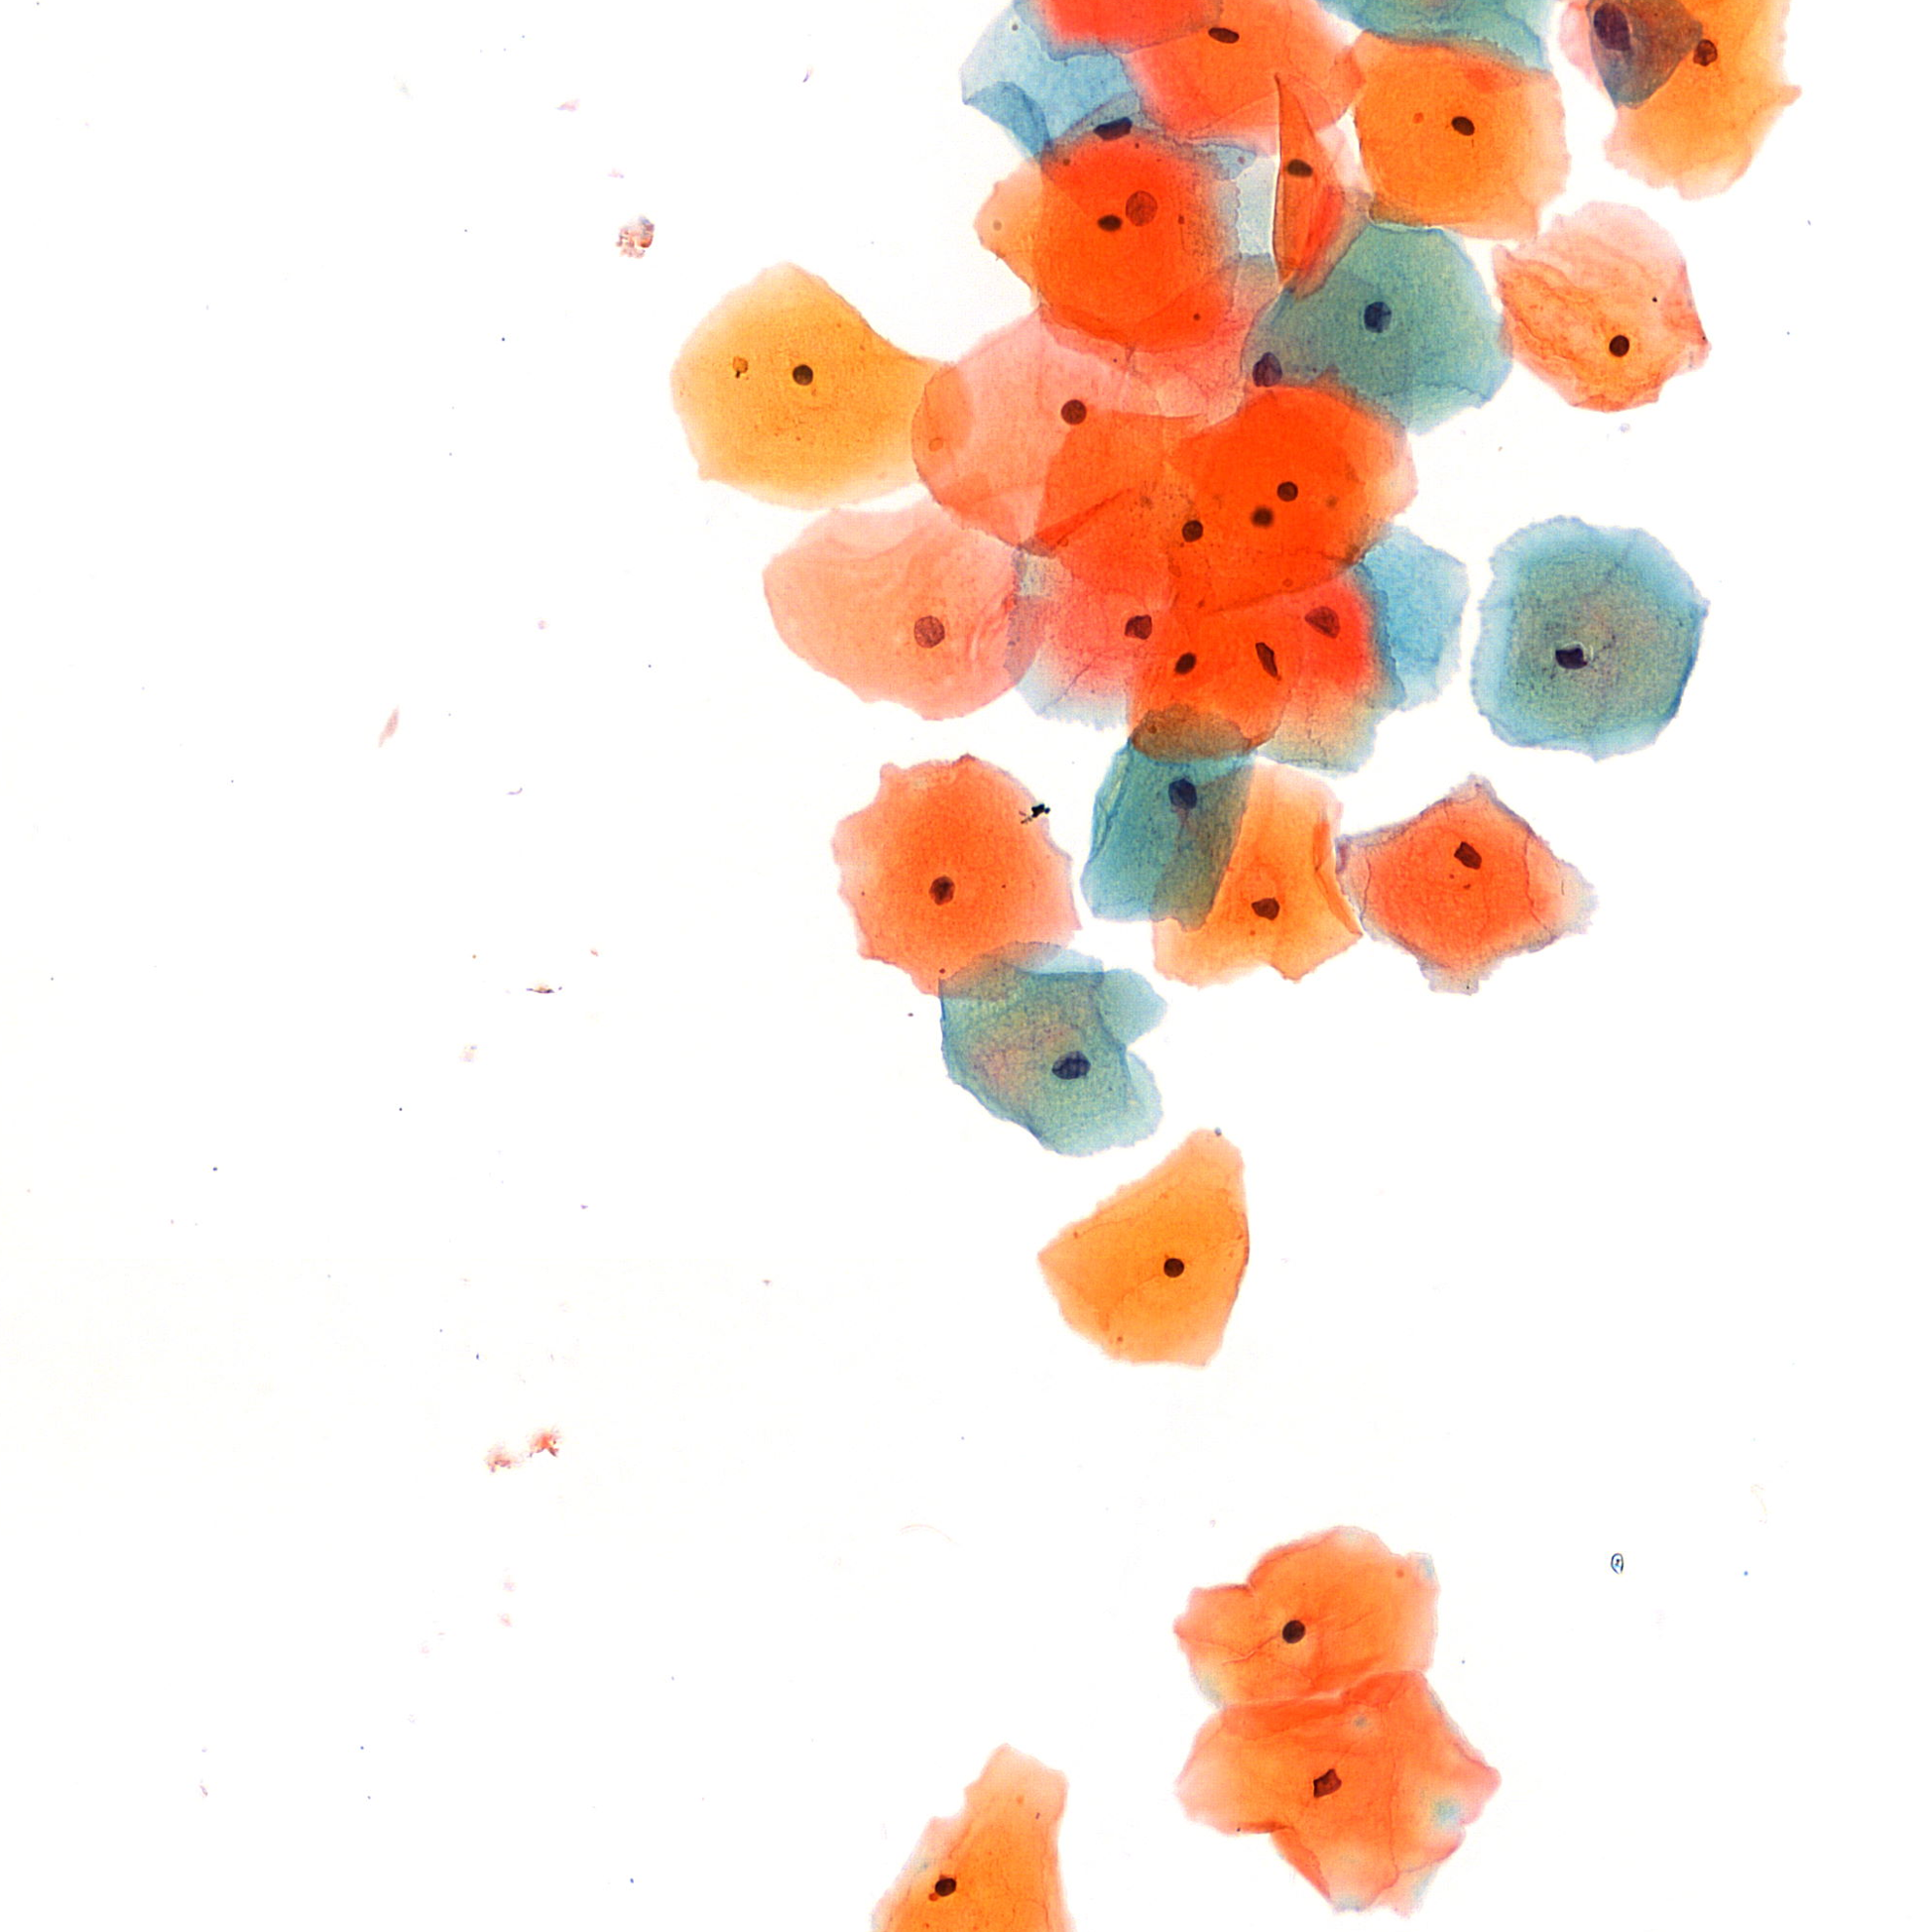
Conventional Pap smear, Papanicolaou stain, scanned with a 20x objective.
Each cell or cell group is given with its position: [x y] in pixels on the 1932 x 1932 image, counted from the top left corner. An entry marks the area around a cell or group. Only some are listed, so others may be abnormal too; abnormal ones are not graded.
Epithelial cell abnormality: [1678 93]
No epithelial abnormality (NILM): [1355 133]; [1389 287]; [1613 313]; [815 385]; [906 625]; [1587 633]; [996 958]; [1155 1255]; [1336 1697]; [978 1828]